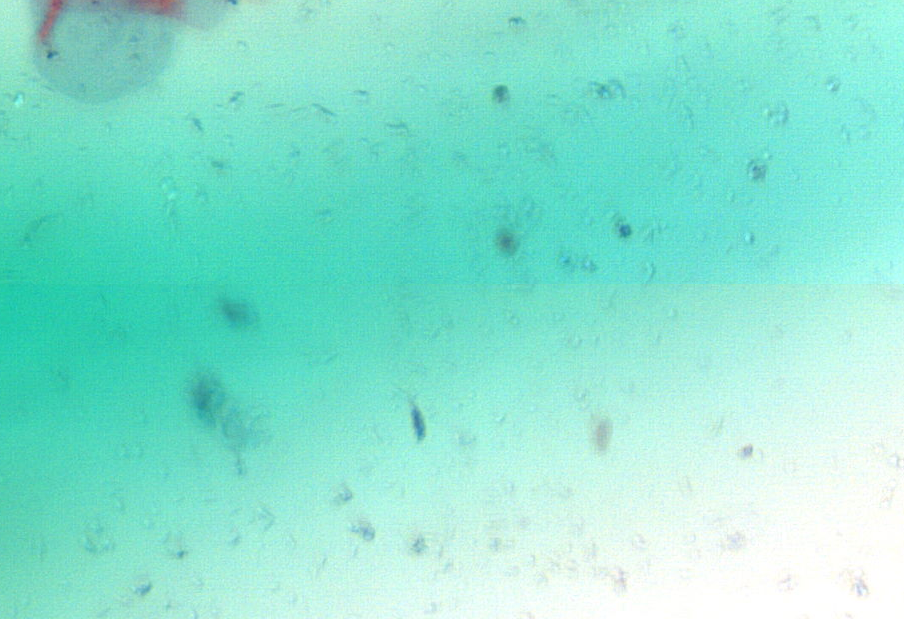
Papanicolaou-stained cervical smear.
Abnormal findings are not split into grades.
Classified as not interpretable.